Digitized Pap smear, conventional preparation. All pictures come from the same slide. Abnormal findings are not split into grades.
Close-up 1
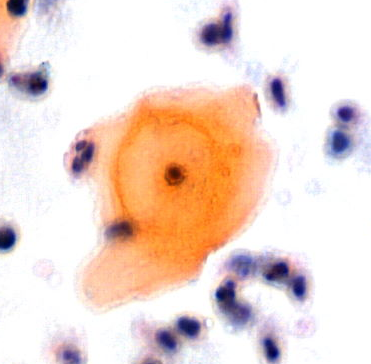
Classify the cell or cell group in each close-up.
Interpretation: negative for intraepithelial lesion or malignancy (NILM).
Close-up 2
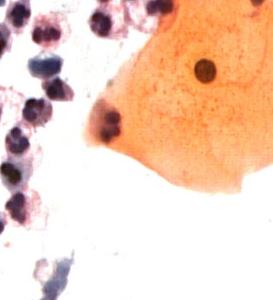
Read as negative for intraepithelial lesion or malignancy (NILM).
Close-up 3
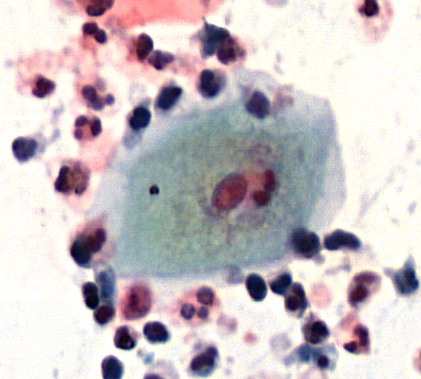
Interpretation: negative for intraepithelial lesion or malignancy (NILM).